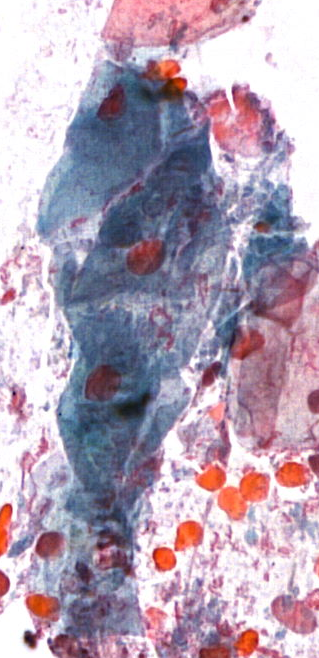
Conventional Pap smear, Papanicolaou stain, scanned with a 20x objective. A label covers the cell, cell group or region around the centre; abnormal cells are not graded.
Interpretation: normal, NILM.